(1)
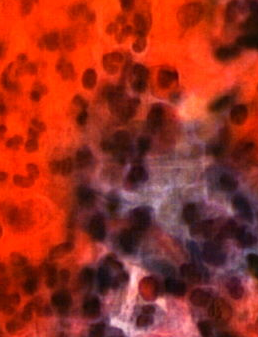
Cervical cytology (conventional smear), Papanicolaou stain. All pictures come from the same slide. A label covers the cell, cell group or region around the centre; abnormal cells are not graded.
Classified as unsuitable for assessment.
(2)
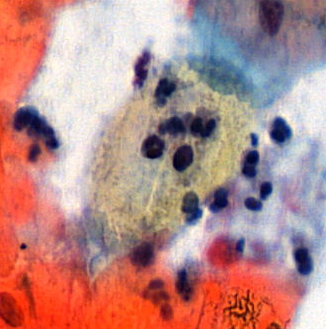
Unsuitable for assessment.
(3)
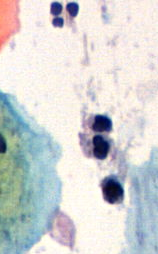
Unsuitable for assessment.
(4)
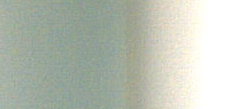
Unsuitable for assessment.
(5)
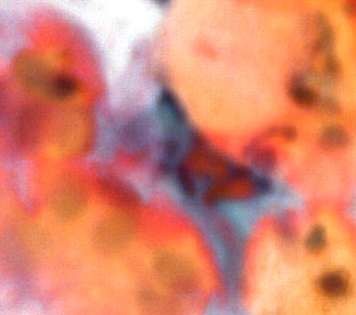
Seen here: unsuitable for assessment.